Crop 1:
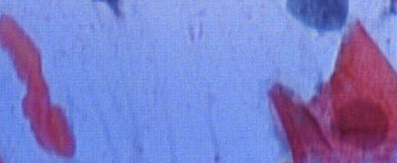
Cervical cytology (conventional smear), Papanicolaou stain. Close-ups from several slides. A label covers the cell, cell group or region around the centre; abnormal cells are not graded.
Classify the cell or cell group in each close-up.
Read as epithelial cell abnormality.
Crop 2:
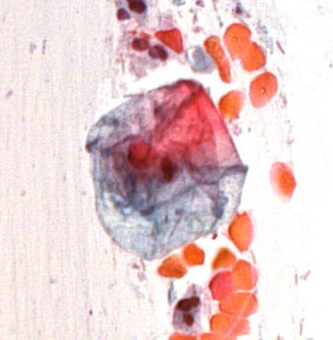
Classified as no epithelial abnormality (NILM).
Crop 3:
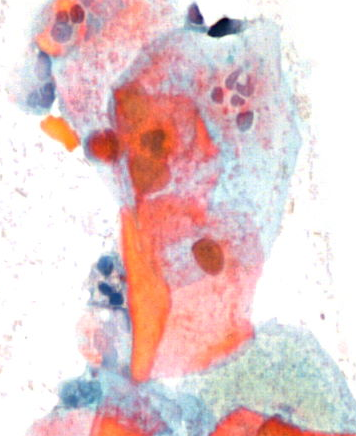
Read as no epithelial abnormality (NILM).